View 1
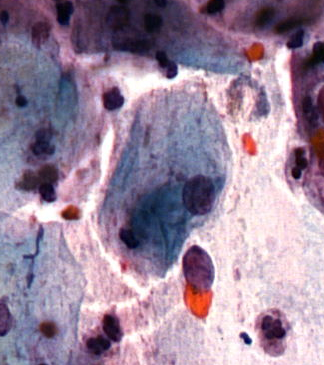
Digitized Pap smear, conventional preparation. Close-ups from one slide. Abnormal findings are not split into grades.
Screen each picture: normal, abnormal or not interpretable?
Classified as negative for intraepithelial lesion or malignancy (NILM).
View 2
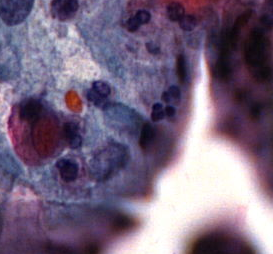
Read as abnormal cells (epithelial cell abnormality).
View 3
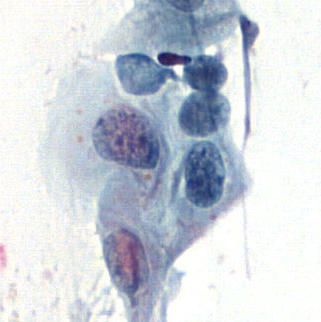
Abnormal cells (epithelial cell abnormality).
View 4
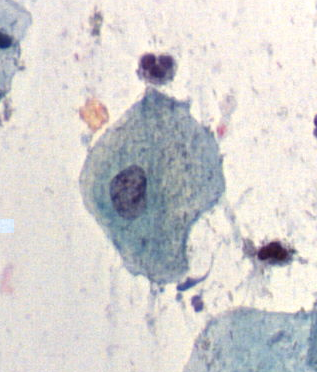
Classified as abnormal cells (epithelial cell abnormality).
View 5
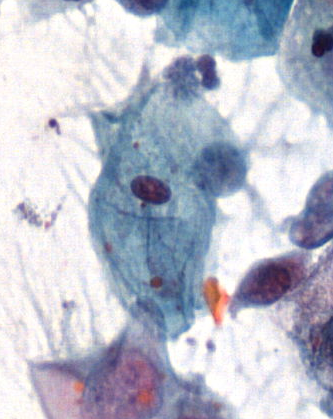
Read as negative for intraepithelial lesion or malignancy (NILM).
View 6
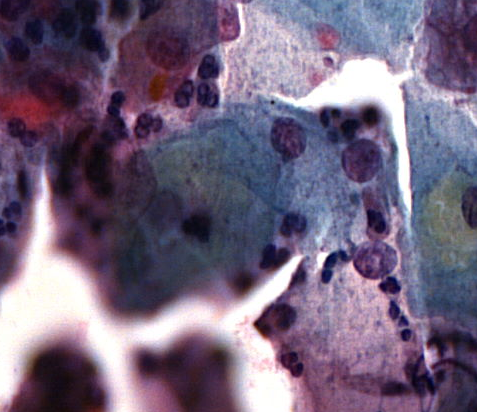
Interpretation: abnormal cells (epithelial cell abnormality).